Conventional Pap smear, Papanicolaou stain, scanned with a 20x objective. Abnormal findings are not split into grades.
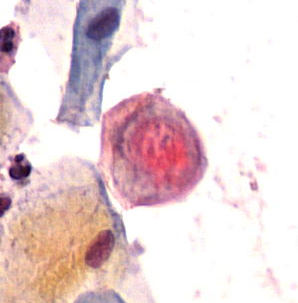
Interpretation: no epithelial abnormality (NILM).